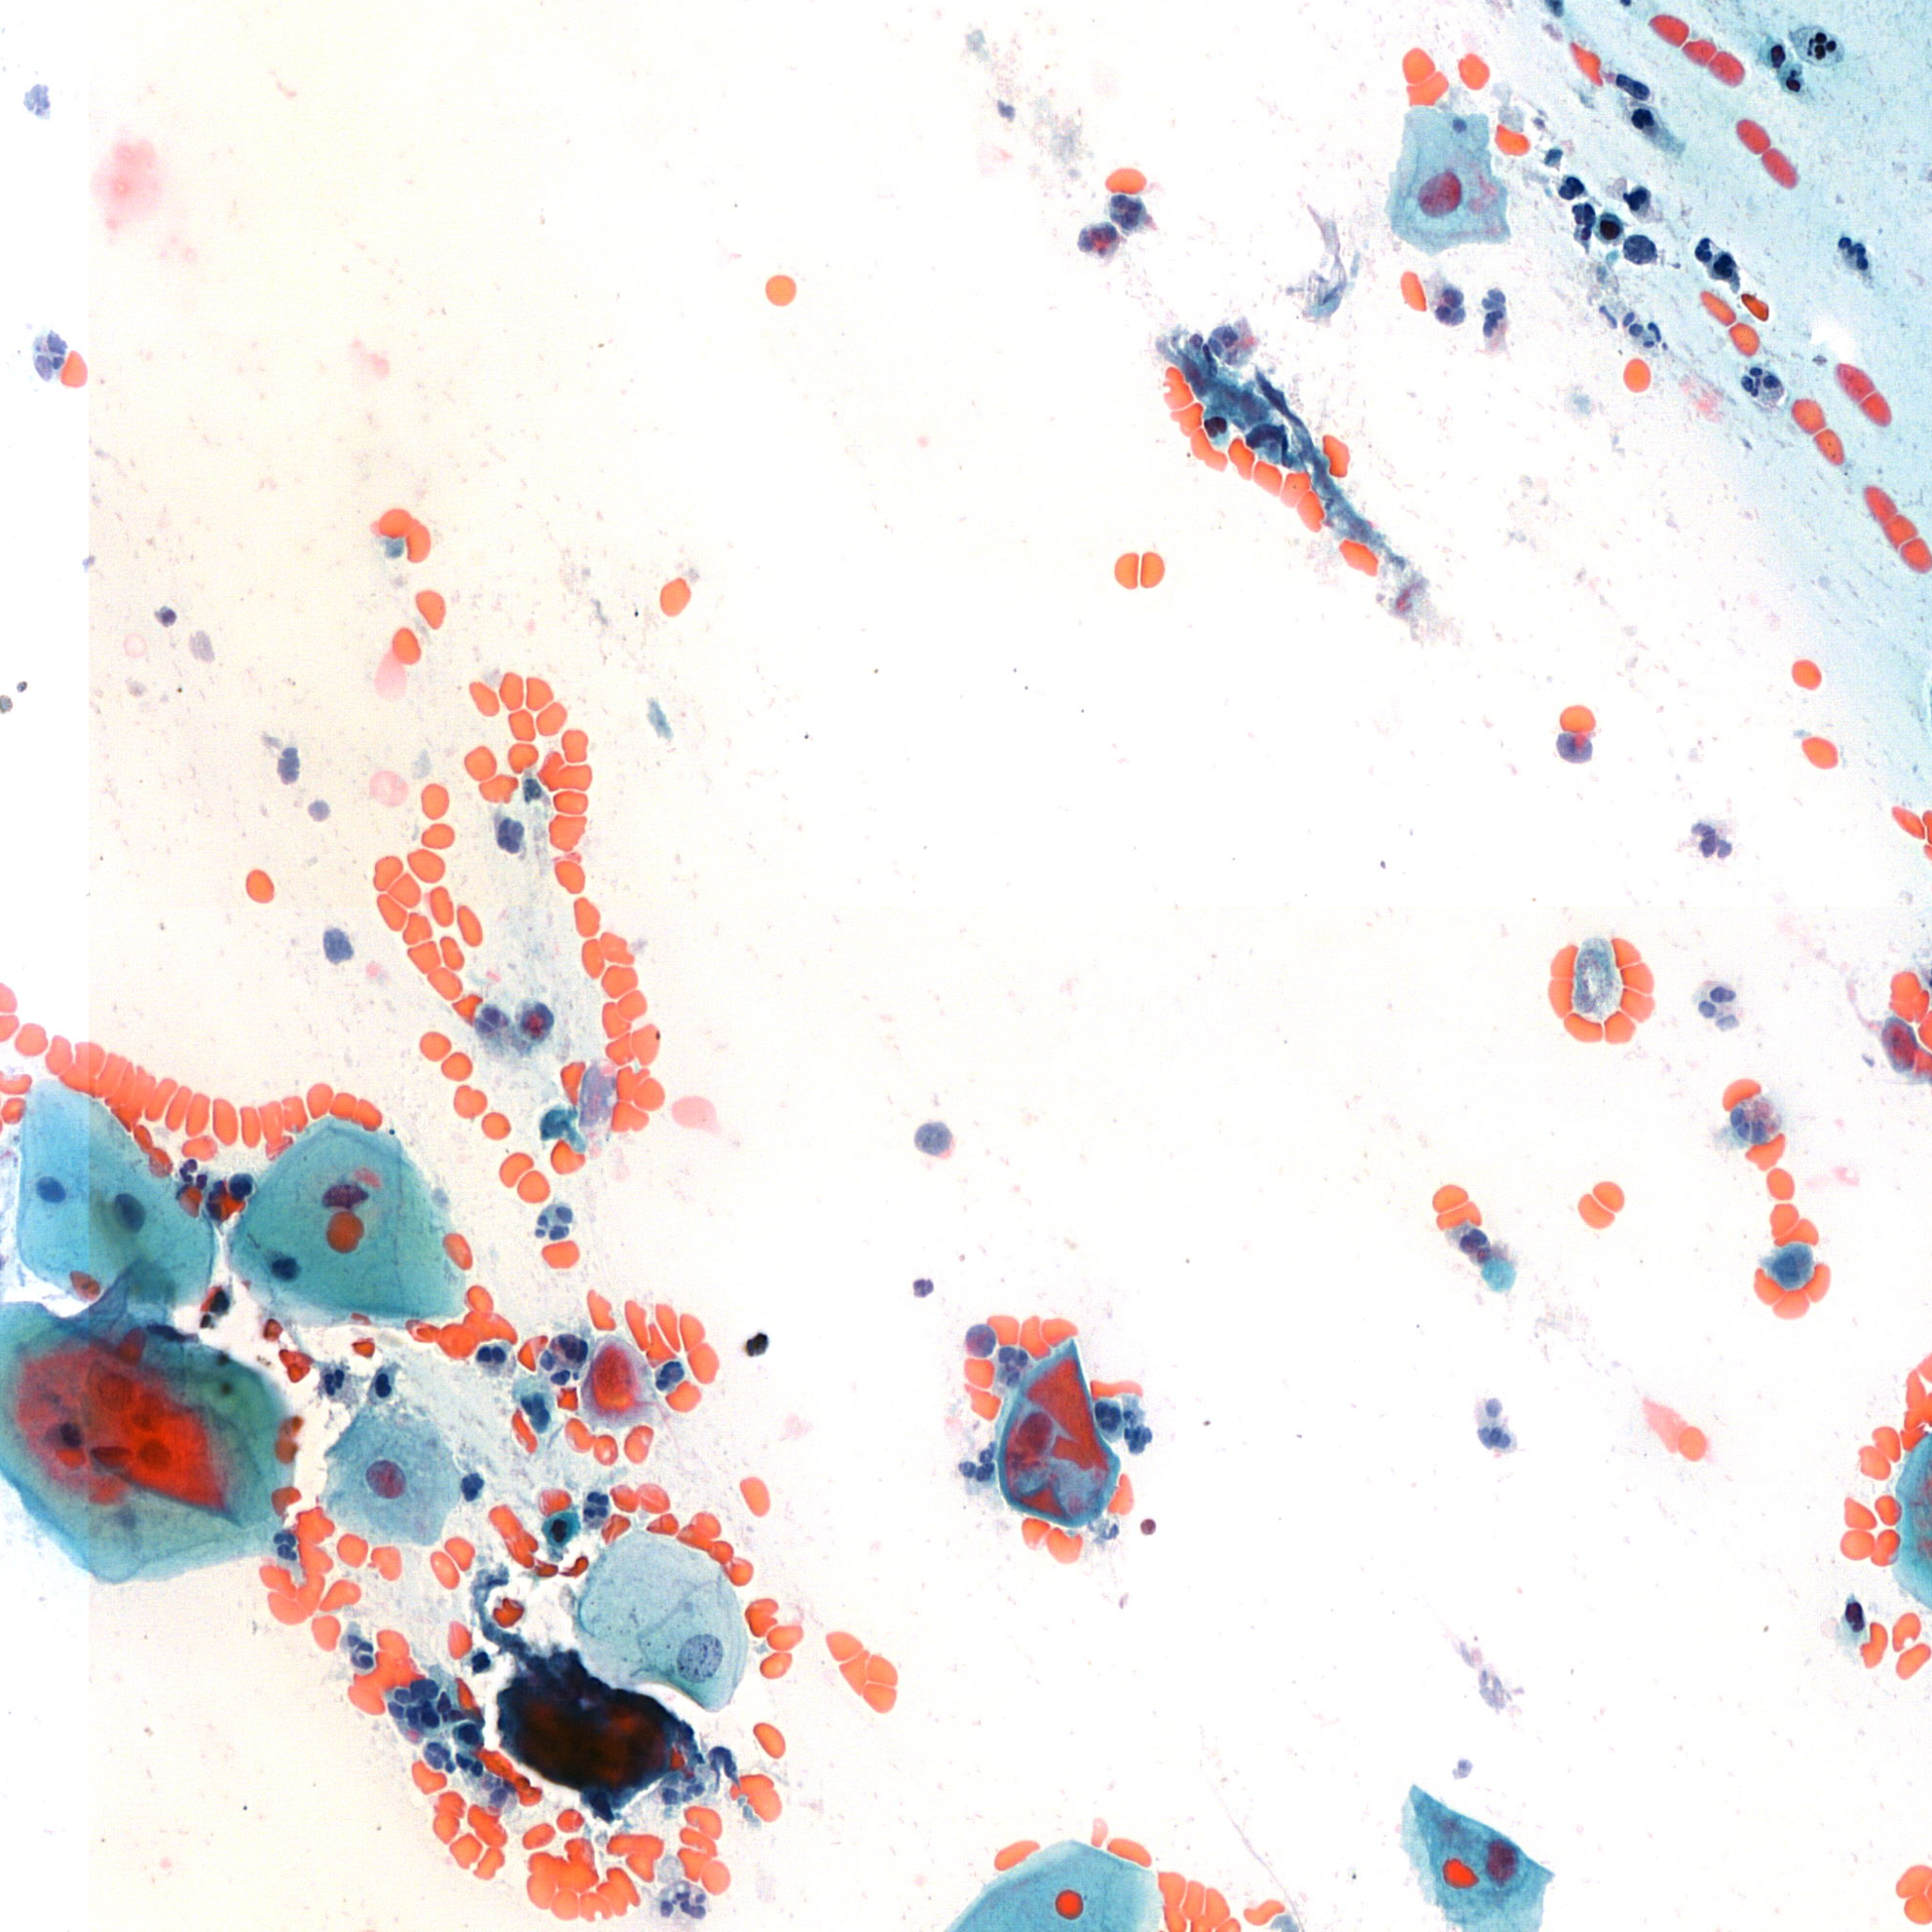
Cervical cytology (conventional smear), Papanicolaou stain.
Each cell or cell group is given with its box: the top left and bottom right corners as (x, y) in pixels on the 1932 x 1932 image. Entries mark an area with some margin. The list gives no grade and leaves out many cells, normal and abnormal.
1. Abnormal cells (epithelial cell abnormality): (1303, 11), (1607, 334)
2. No epithelial abnormality (NILM): (482, 1441), (835, 1790)
3. No epithelial abnormality (NILM): (408, 1574), (718, 1863)